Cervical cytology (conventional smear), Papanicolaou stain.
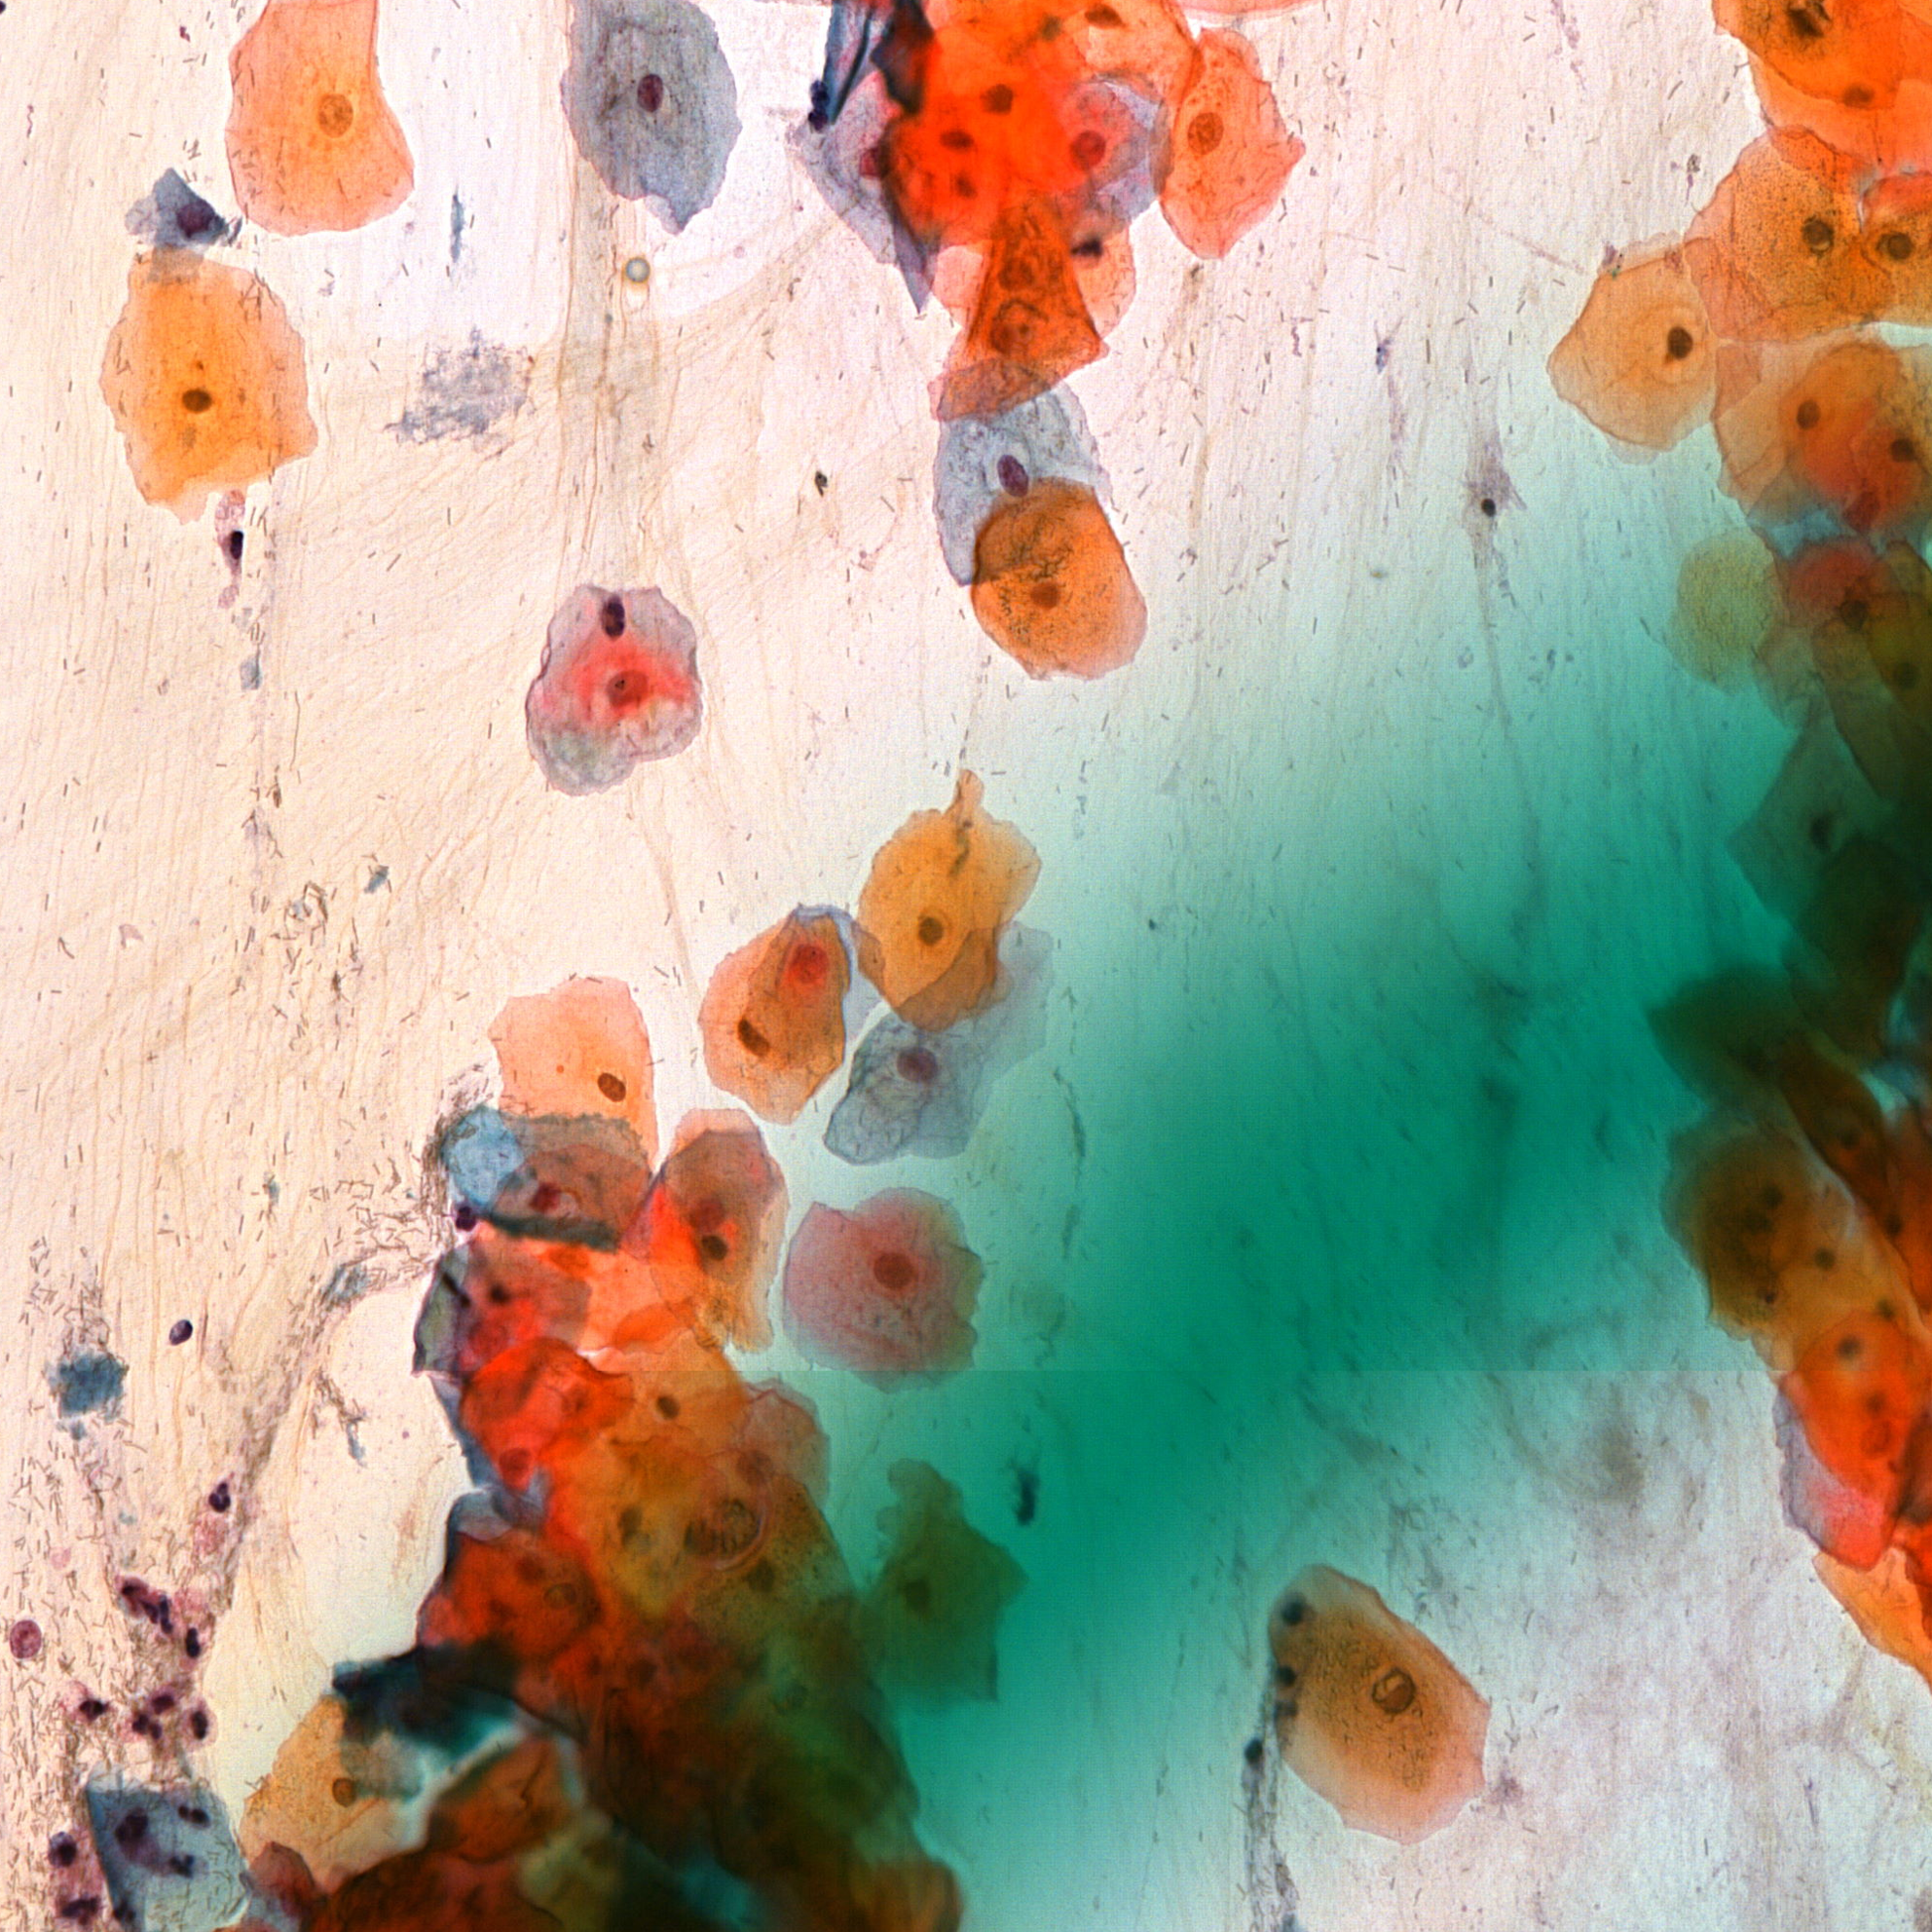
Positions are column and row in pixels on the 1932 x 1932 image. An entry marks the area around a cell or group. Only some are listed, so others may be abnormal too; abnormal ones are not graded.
- column 323, row 153: normal cells (NILM)
- column 1845, row 428: normal cells (NILM)
- column 1050, row 578: normal cells (NILM)
- column 948, row 917: normal cells (NILM)
- column 781, row 1013: normal cells (NILM)
- column 640, row 1080: normal cells (NILM)
- column 879, row 1276: normal cells (NILM)
- column 1395, row 1701: normal cells (NILM)
- column 447, row 1830: normal cells (NILM)